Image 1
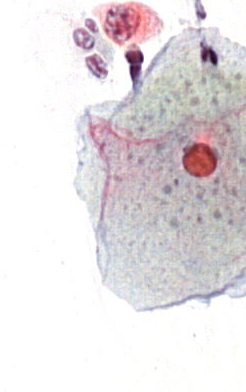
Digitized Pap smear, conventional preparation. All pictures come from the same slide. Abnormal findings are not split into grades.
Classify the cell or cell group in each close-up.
Interpretation: negative for intraepithelial lesion or malignancy (NILM).
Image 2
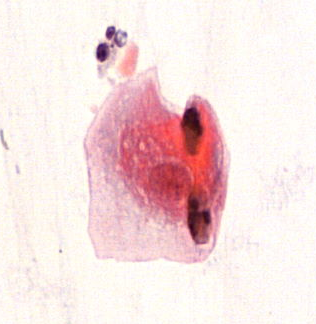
Read as negative for intraepithelial lesion or malignancy (NILM).
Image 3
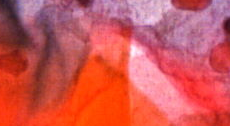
Interpretation: not interpretable.
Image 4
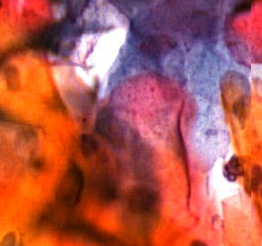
Classified as not interpretable.
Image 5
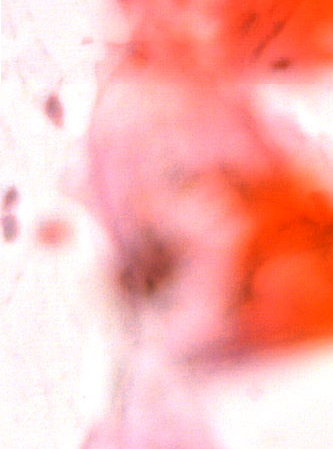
Classified as not interpretable.
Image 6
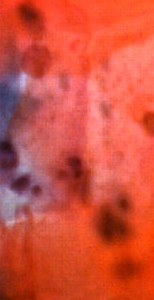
Seen here: not interpretable.
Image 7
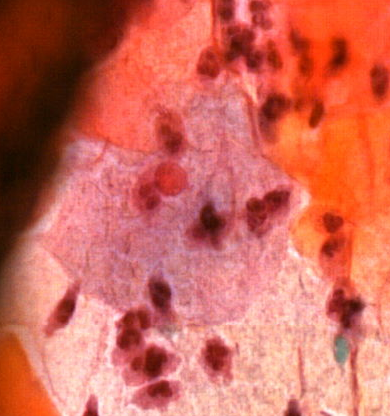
Read as not interpretable.
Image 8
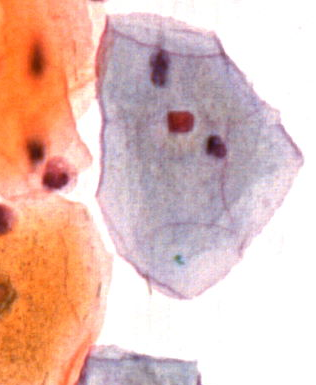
Seen here: negative for intraepithelial lesion or malignancy (NILM).